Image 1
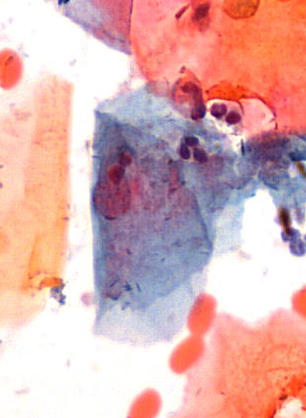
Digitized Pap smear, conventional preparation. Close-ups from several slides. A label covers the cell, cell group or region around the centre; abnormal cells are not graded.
{"screening_result": "not interpretable"}
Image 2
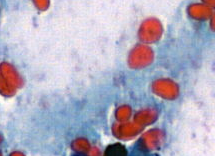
{"screening_result": "not interpretable"}
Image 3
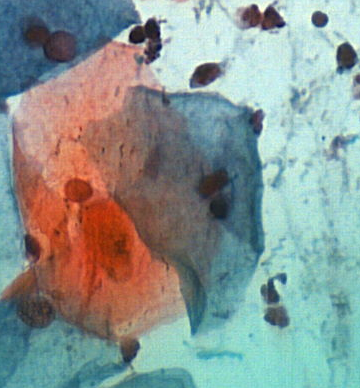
{"screening_result": "normal cells (NILM)"}
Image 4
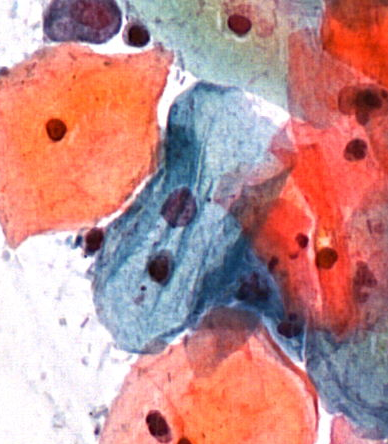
{"screening_result": "normal cells (NILM)"}
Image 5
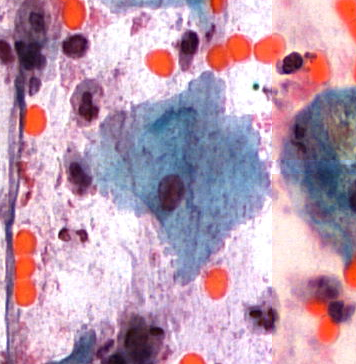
{"screening_result": "normal cells (NILM)"}